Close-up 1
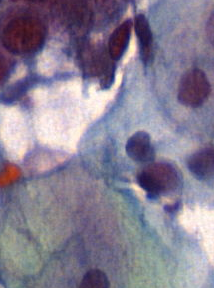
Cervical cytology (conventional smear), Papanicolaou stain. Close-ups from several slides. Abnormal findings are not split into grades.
Screening result: negative for intraepithelial lesion or malignancy (NILM)
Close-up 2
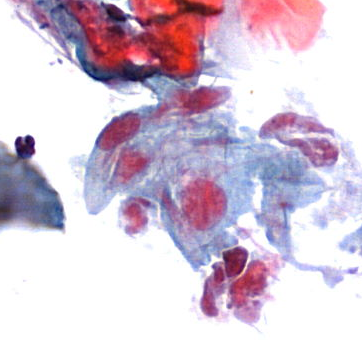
Screening result: negative for intraepithelial lesion or malignancy (NILM)
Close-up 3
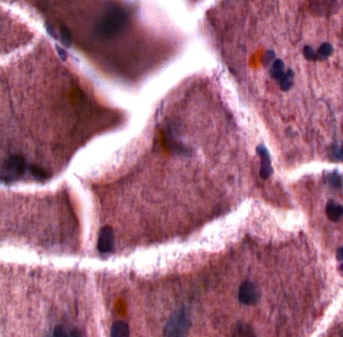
Screening result: not interpretable